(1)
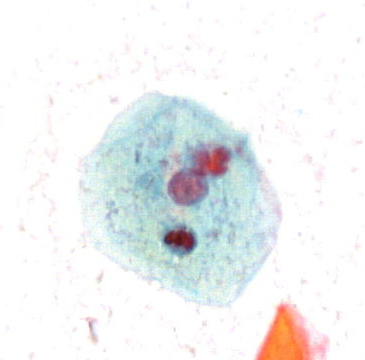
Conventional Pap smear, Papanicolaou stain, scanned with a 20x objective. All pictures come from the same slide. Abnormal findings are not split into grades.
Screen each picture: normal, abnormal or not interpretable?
No epithelial abnormality (NILM).
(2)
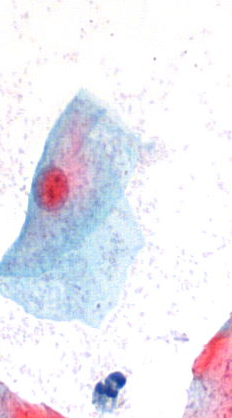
Seen here: no epithelial abnormality (NILM).
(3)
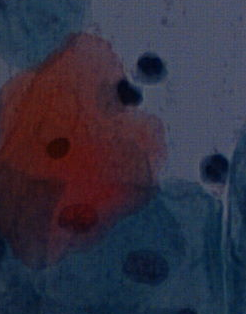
No epithelial abnormality (NILM).
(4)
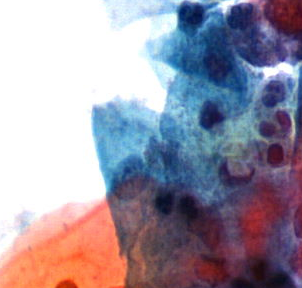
Interpretation: no epithelial abnormality (NILM).
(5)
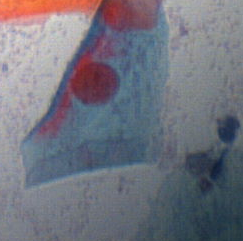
Classified as no epithelial abnormality (NILM).